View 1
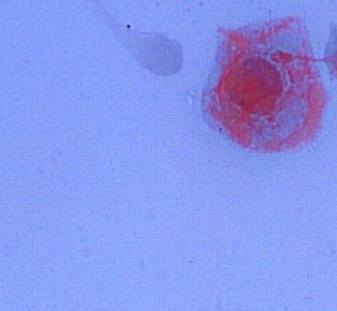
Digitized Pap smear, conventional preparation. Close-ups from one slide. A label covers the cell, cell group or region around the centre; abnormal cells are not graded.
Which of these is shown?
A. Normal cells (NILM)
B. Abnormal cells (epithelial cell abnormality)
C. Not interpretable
C. Not interpretable
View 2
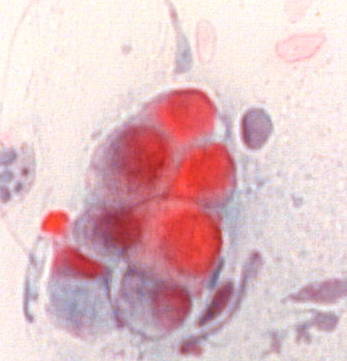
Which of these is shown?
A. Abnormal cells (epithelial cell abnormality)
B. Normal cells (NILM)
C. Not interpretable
B. Normal cells (NILM)
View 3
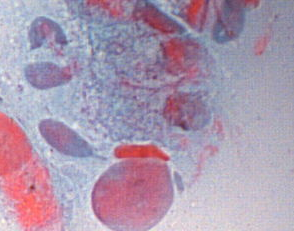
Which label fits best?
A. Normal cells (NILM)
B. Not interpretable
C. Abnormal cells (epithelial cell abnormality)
B. Not interpretable